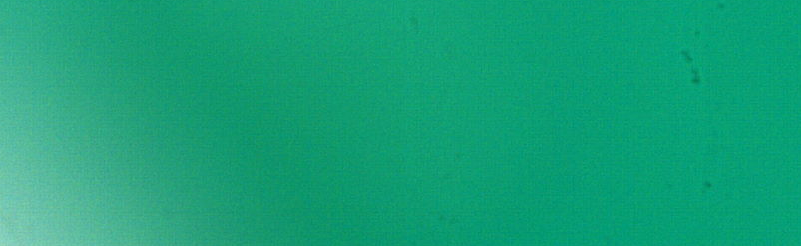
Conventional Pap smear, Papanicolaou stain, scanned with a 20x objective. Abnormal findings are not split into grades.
Interpretation: unsuitable for assessment.